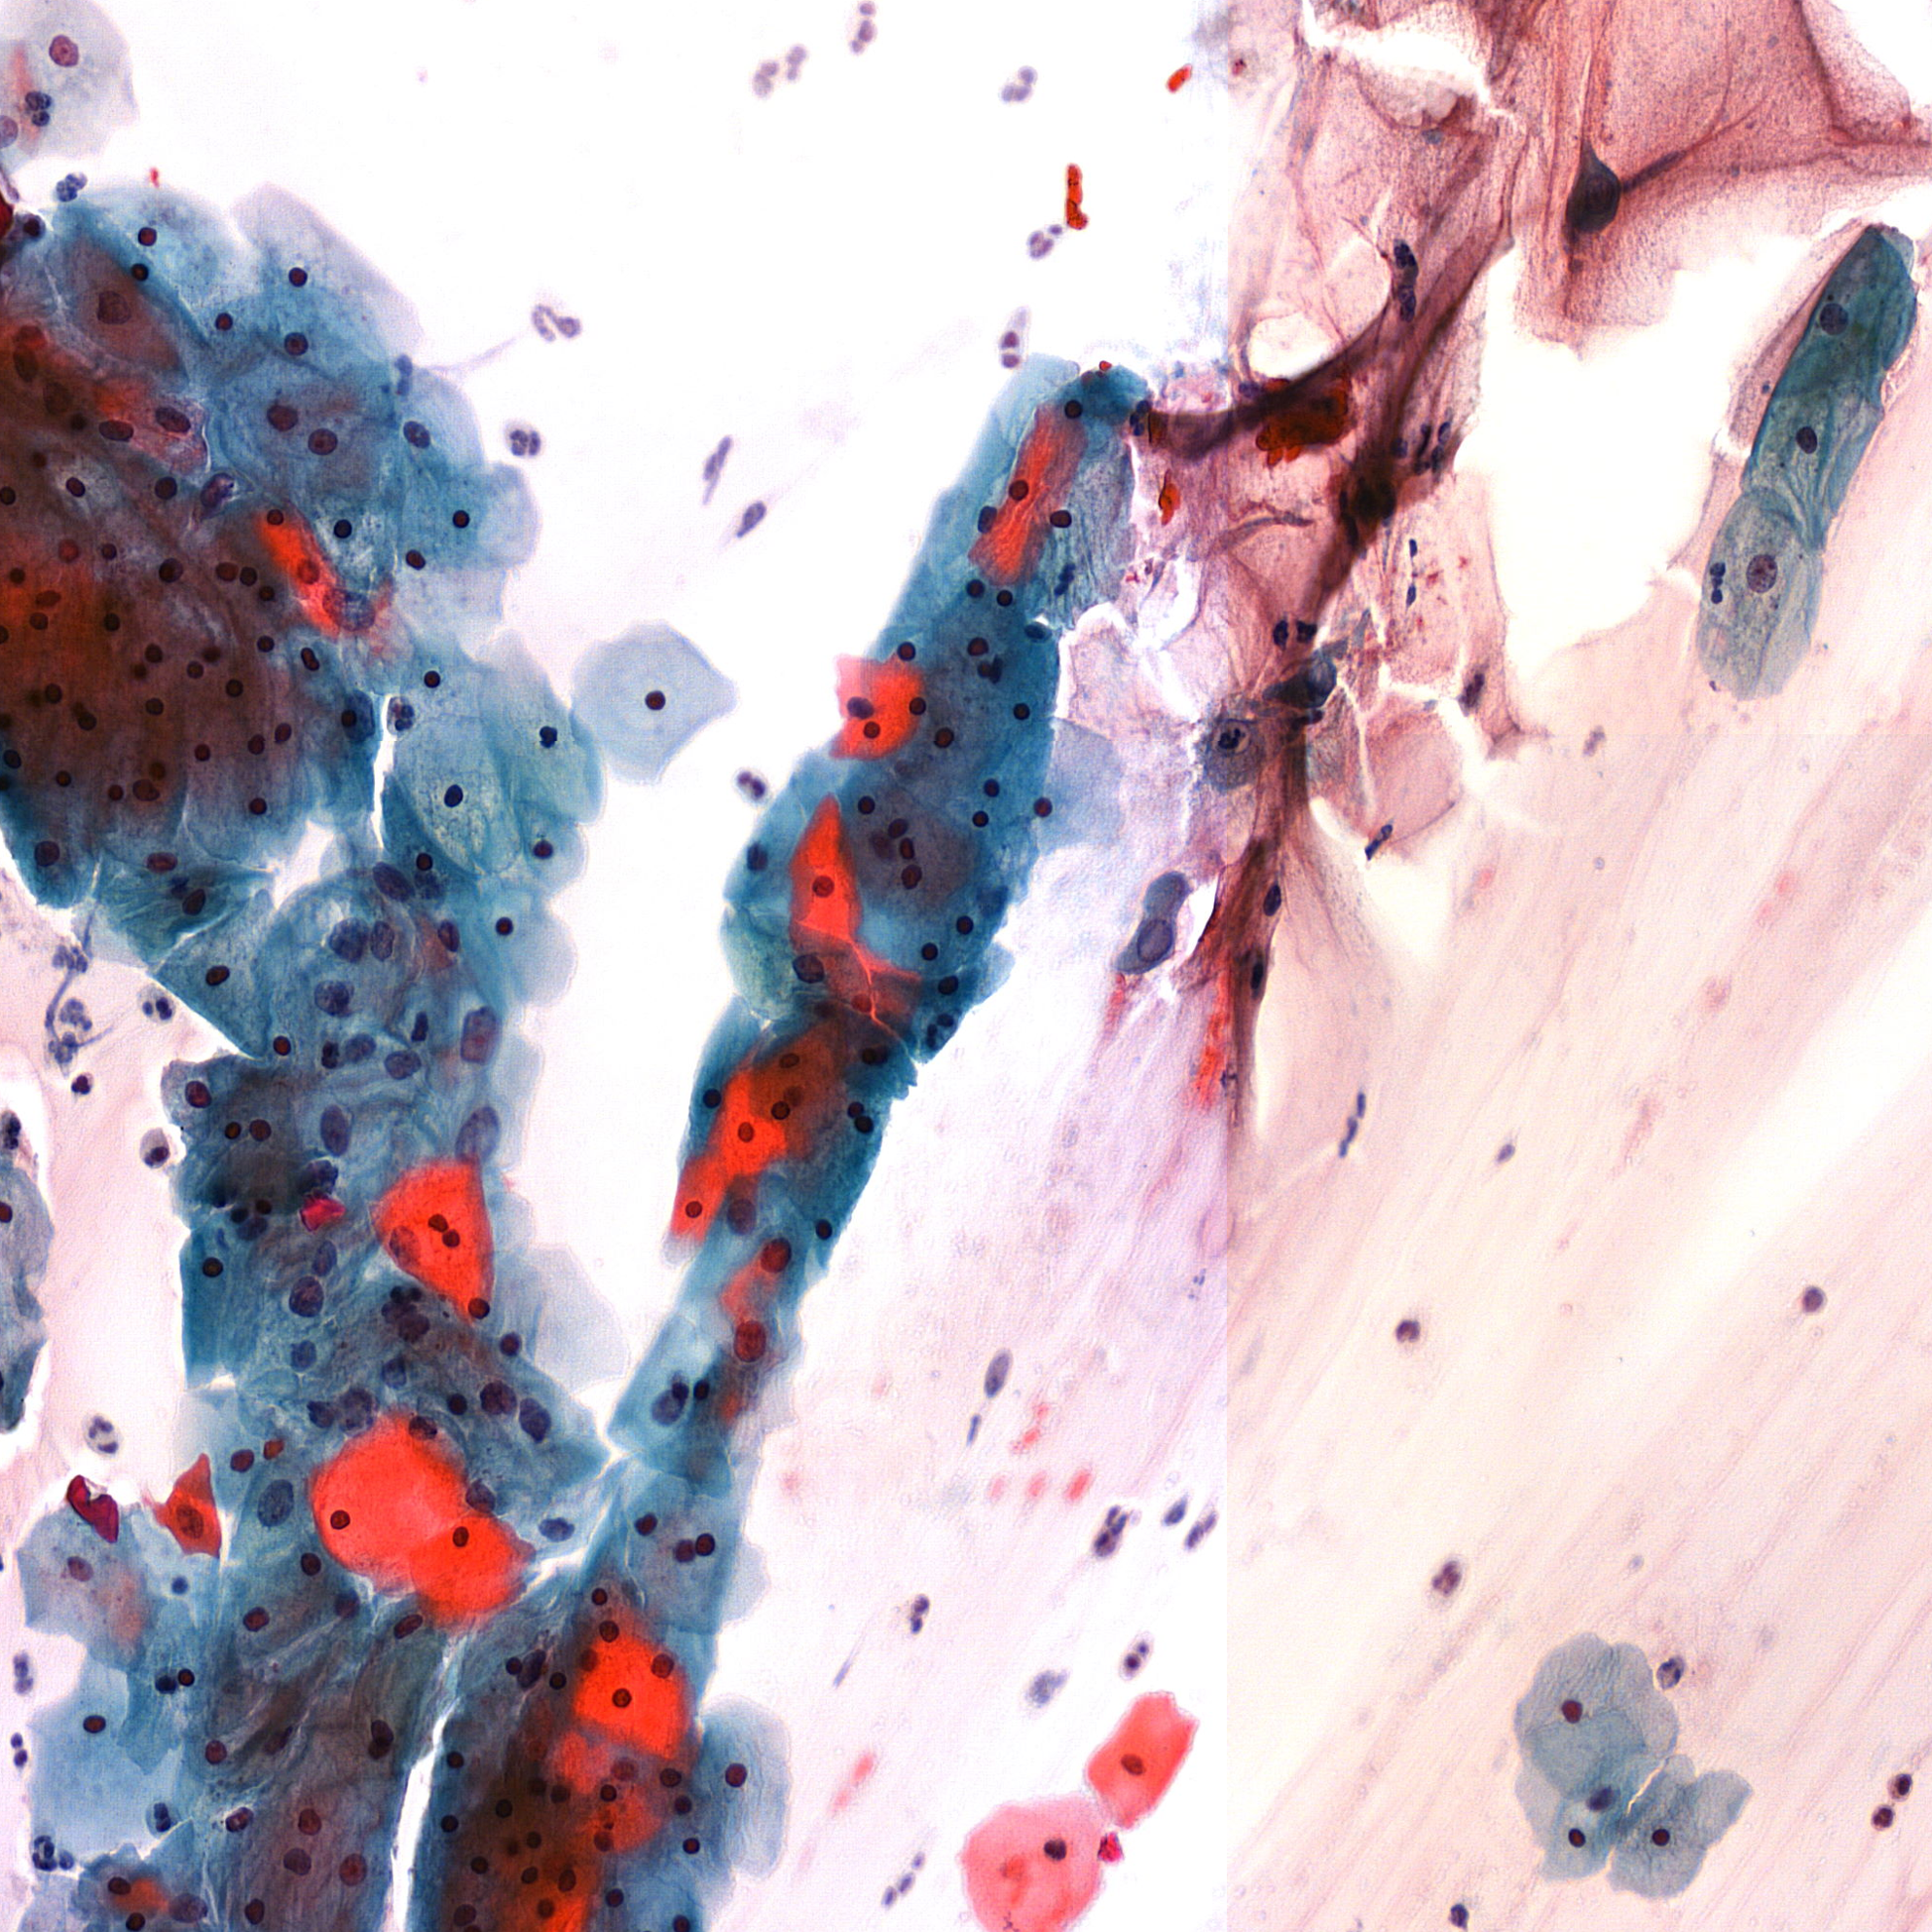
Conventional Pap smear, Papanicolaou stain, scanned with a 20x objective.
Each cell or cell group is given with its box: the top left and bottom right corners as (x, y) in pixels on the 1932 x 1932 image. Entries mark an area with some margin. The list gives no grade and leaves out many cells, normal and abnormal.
Normal cells (NILM): (1650, 168), (1931, 480); (792, 415), (1156, 995); (227, 1331), (619, 1723)